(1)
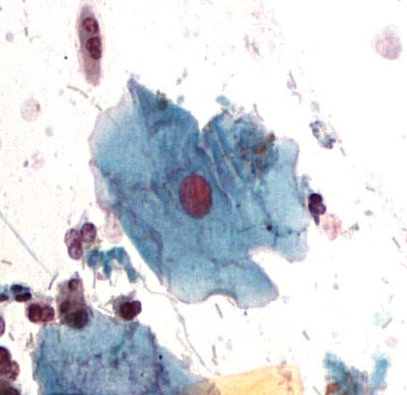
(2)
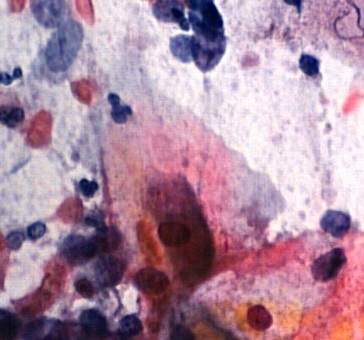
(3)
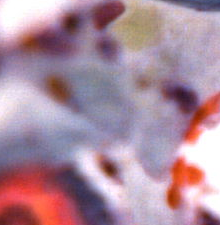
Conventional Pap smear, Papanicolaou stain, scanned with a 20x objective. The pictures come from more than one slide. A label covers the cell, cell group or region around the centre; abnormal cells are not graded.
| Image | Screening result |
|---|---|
| 1 | negative for intraepithelial lesion or malignancy (NILM) |
| 2 | negative for intraepithelial lesion or malignancy (NILM) |
| 3 | unsuitable for assessment |